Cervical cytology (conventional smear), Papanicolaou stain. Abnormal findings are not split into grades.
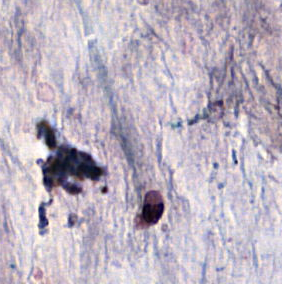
Screening result: not suitable for evaluation